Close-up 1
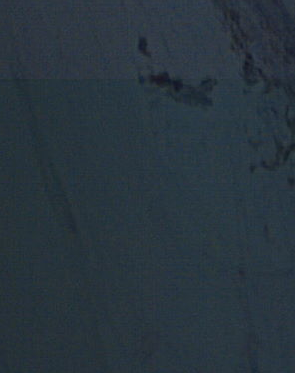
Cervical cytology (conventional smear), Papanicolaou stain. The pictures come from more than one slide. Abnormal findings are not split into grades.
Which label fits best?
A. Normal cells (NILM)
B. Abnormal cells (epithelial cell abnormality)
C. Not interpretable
C. Not interpretable
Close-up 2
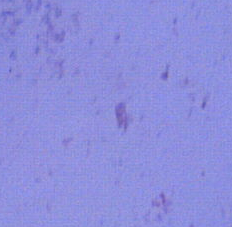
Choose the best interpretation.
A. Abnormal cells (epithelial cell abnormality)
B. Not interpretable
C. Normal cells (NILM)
B. Not interpretable
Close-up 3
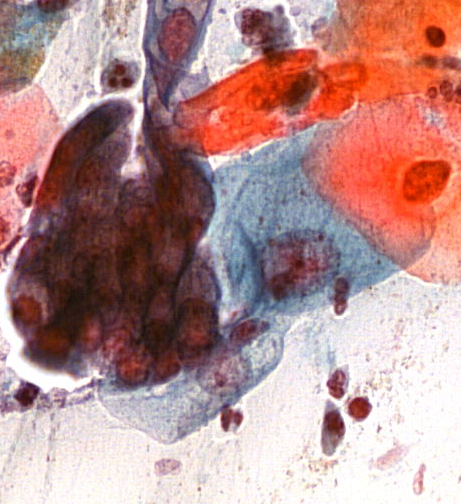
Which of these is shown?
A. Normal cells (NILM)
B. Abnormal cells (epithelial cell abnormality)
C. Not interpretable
B. Abnormal cells (epithelial cell abnormality)